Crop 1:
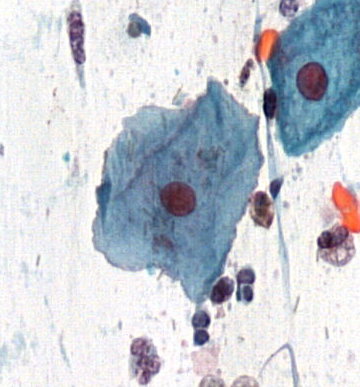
Papanicolaou-stained cervical smear.
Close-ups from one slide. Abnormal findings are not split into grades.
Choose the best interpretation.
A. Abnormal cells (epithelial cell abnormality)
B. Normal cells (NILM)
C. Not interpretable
B. Normal cells (NILM)
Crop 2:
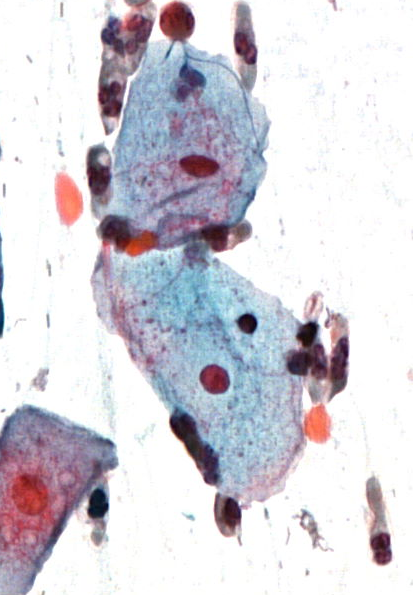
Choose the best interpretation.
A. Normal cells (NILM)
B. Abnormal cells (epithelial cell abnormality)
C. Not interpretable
A. Normal cells (NILM)
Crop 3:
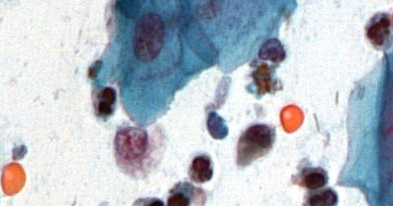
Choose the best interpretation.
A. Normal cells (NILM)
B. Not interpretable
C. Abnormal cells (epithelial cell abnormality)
A. Normal cells (NILM)